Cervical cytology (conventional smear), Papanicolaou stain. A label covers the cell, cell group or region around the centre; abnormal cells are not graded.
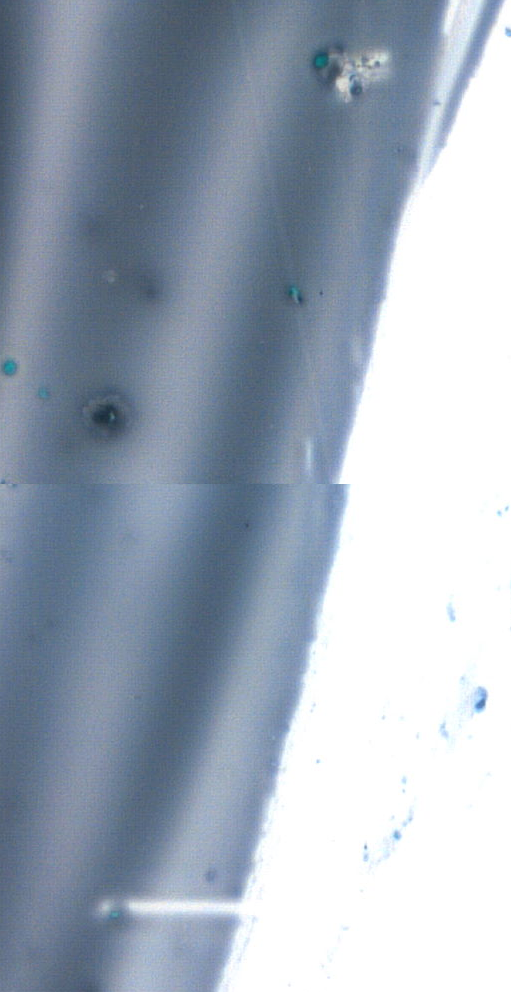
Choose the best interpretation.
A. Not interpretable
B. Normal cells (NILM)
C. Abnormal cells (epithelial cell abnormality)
A. Not interpretable